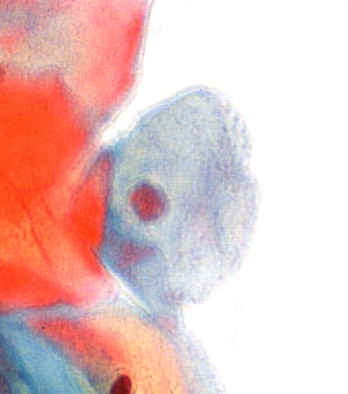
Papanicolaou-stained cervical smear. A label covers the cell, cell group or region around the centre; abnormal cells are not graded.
Classified as not suitable for evaluation.